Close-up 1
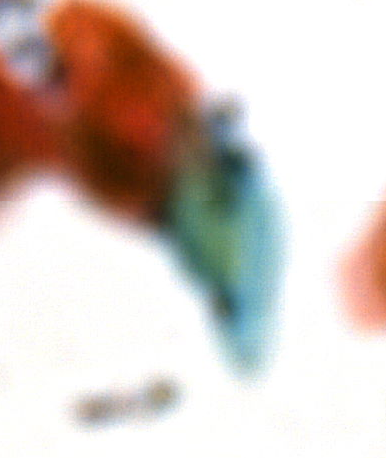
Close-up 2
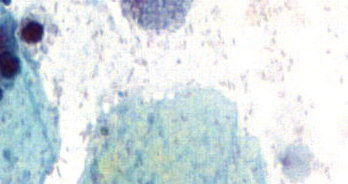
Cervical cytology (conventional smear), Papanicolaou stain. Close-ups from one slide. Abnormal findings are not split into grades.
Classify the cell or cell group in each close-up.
Close-up 1: not interpretable
Close-up 2: not interpretable